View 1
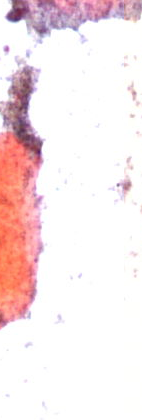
Cervical cytology (conventional smear), Papanicolaou stain.
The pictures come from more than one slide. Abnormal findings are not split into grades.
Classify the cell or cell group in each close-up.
Unsuitable for assessment.
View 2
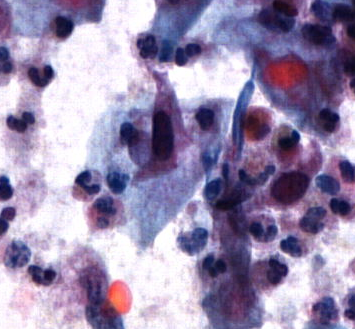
Read as abnormal cells (epithelial cell abnormality).
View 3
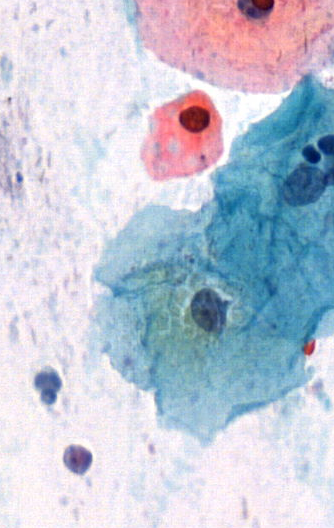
Seen here: no epithelial abnormality (NILM).
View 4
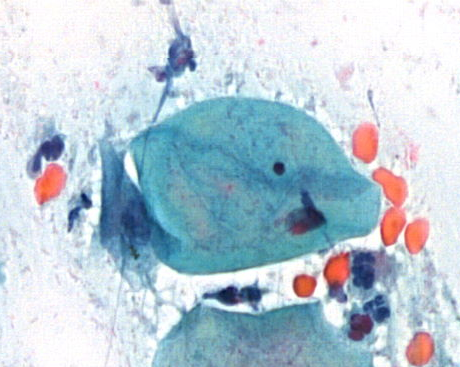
Interpretation: no epithelial abnormality (NILM).